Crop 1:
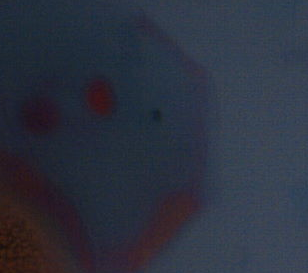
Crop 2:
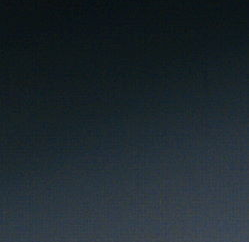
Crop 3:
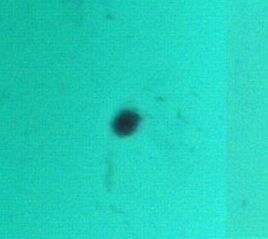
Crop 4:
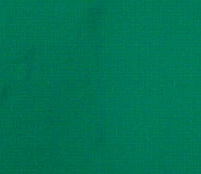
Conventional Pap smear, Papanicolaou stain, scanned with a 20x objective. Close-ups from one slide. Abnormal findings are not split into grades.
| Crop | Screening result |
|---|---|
| 1 | not suitable for evaluation |
| 2 | not suitable for evaluation |
| 3 | not suitable for evaluation |
| 4 | not suitable for evaluation |